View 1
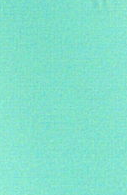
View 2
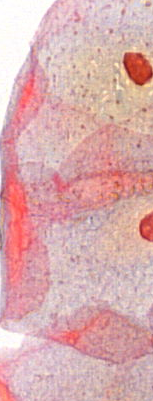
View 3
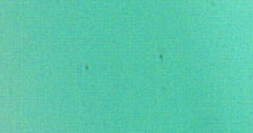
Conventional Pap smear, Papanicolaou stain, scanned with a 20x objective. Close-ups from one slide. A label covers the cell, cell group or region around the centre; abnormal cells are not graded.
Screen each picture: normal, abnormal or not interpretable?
View 1: not suitable for evaluation
View 2: not suitable for evaluation
View 3: not suitable for evaluation